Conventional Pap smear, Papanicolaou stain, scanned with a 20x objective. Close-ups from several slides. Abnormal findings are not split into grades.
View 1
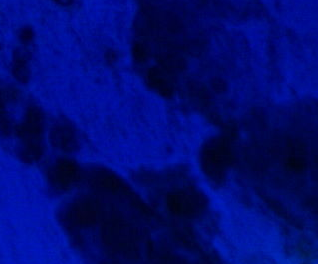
Seen here: unsuitable for assessment.
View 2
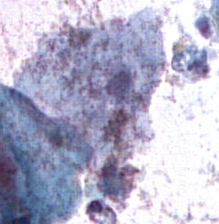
Unsuitable for assessment.
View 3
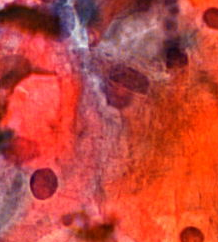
Seen here: unsuitable for assessment.
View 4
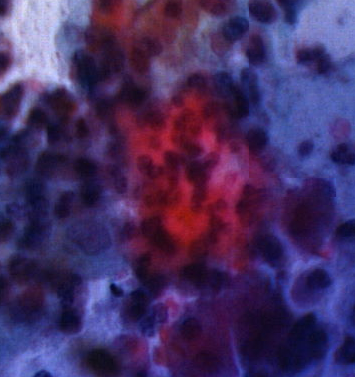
Read as unsuitable for assessment.
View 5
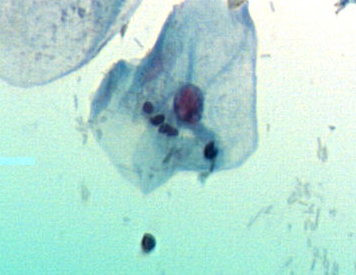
Interpretation: no epithelial abnormality (NILM).
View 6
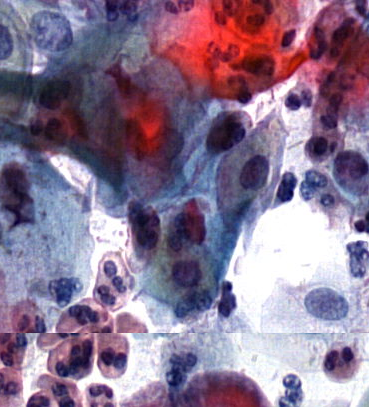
Read as abnormal epithelial cells.